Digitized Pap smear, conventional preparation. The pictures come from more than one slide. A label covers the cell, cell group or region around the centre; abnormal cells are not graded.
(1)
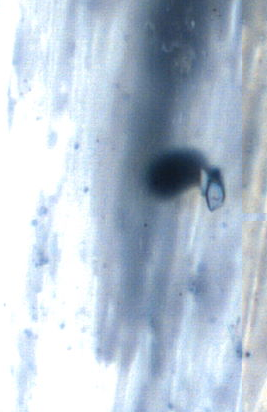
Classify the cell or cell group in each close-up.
Read as not suitable for evaluation.
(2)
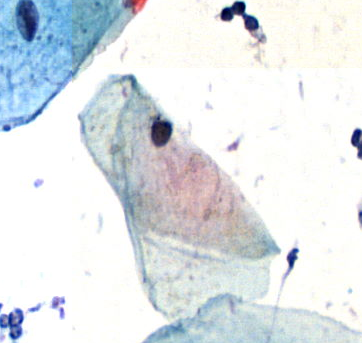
Interpretation: normal, NILM.
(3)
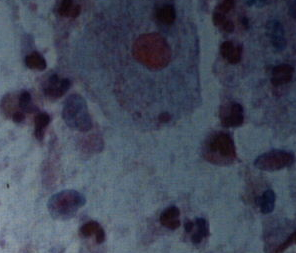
Interpretation: not suitable for evaluation.
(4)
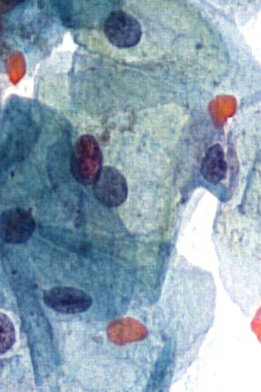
Seen here: normal, NILM.
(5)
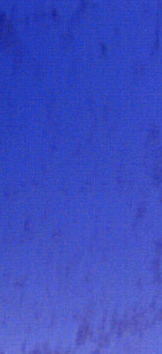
Classified as not suitable for evaluation.